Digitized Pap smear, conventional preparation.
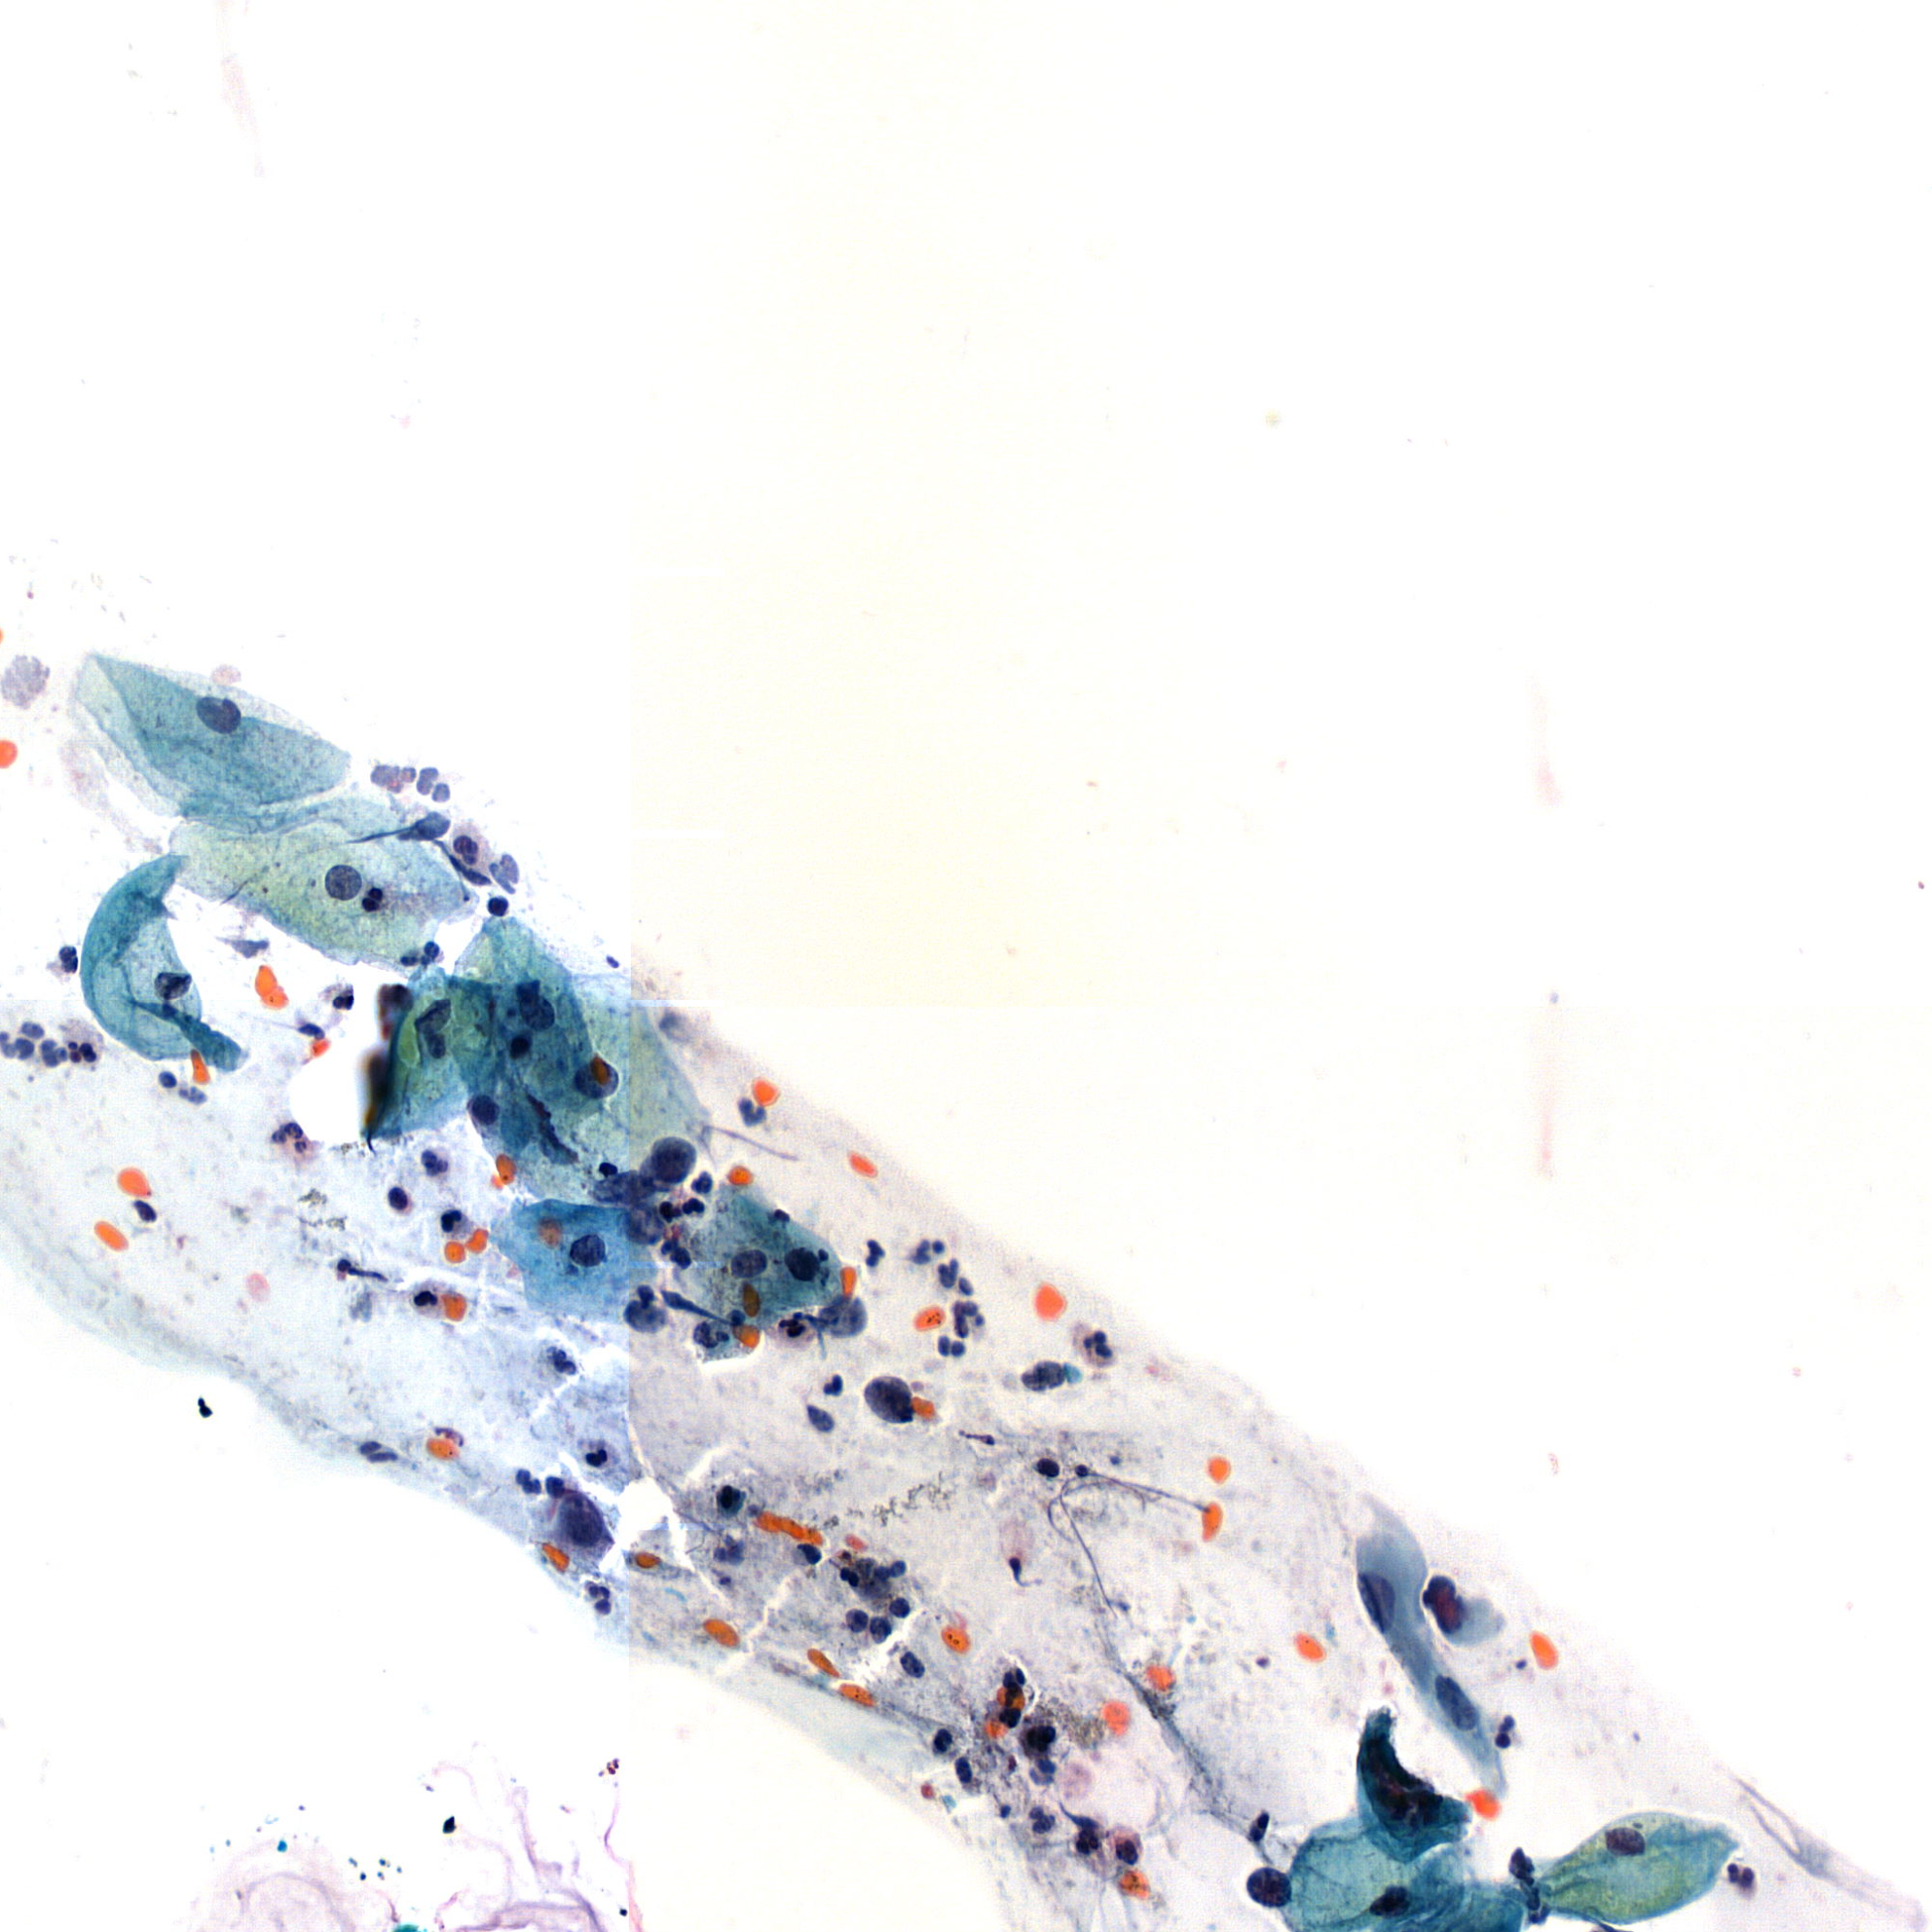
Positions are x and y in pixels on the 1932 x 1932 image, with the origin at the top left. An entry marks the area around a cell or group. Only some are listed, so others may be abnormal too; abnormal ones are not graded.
- x=229, y=753: normal cells (NILM)
- x=128, y=965: normal cells (NILM)
- x=543, y=1121: normal cells (NILM)
- x=771, y=1267: normal cells (NILM)
- x=571, y=1434: normal cells (NILM)
- x=1410, y=1642: abnormal cells (epithelial cell abnormality)
- x=1378, y=1876: normal cells (NILM)
- x=1626, y=1878: normal cells (NILM)